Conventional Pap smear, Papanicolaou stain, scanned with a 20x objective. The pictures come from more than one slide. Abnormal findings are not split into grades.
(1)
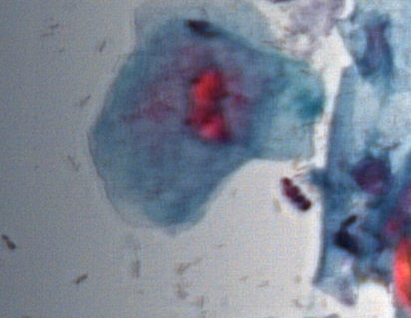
Unsuitable for assessment.
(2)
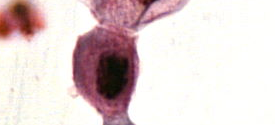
Epithelial cell abnormality.
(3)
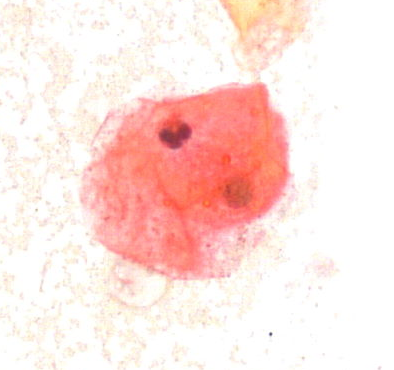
Normal, NILM.
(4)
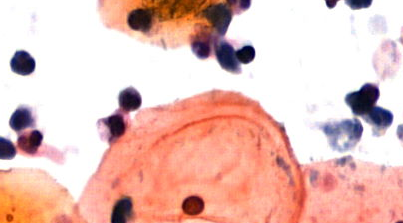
Read as normal, NILM.
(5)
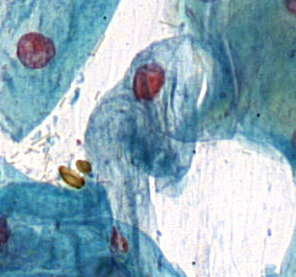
Seen here: normal, NILM.